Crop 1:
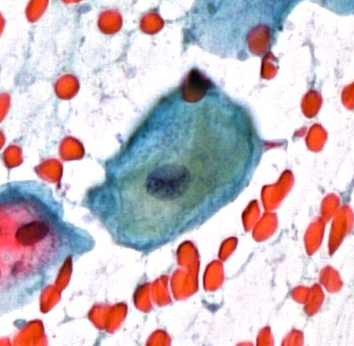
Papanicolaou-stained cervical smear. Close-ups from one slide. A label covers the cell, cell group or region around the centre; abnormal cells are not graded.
{"screening_result": "normal cells (NILM)"}
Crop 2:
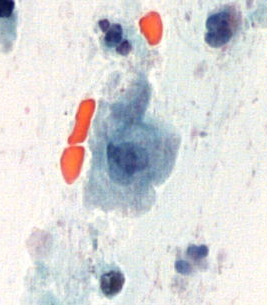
{"screening_result": "normal cells (NILM)"}
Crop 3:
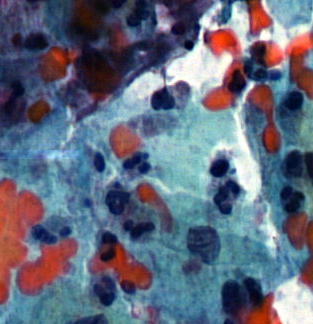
{"screening_result": "normal cells (NILM)"}
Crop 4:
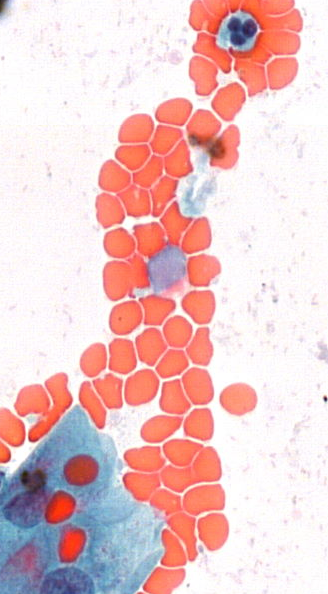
{"screening_result": "normal cells (NILM)"}
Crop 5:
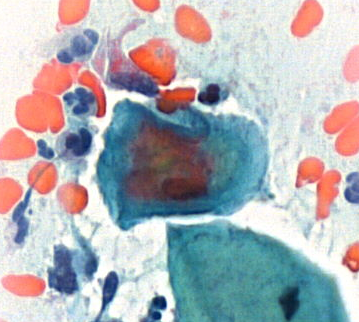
{"screening_result": "normal cells (NILM)"}